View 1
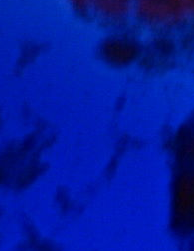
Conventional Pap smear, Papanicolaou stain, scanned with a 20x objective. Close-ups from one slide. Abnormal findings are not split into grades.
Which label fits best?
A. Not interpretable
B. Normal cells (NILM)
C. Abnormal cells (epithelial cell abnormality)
A. Not interpretable
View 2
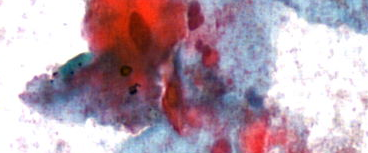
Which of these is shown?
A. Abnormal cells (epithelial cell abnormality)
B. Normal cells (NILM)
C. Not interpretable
C. Not interpretable